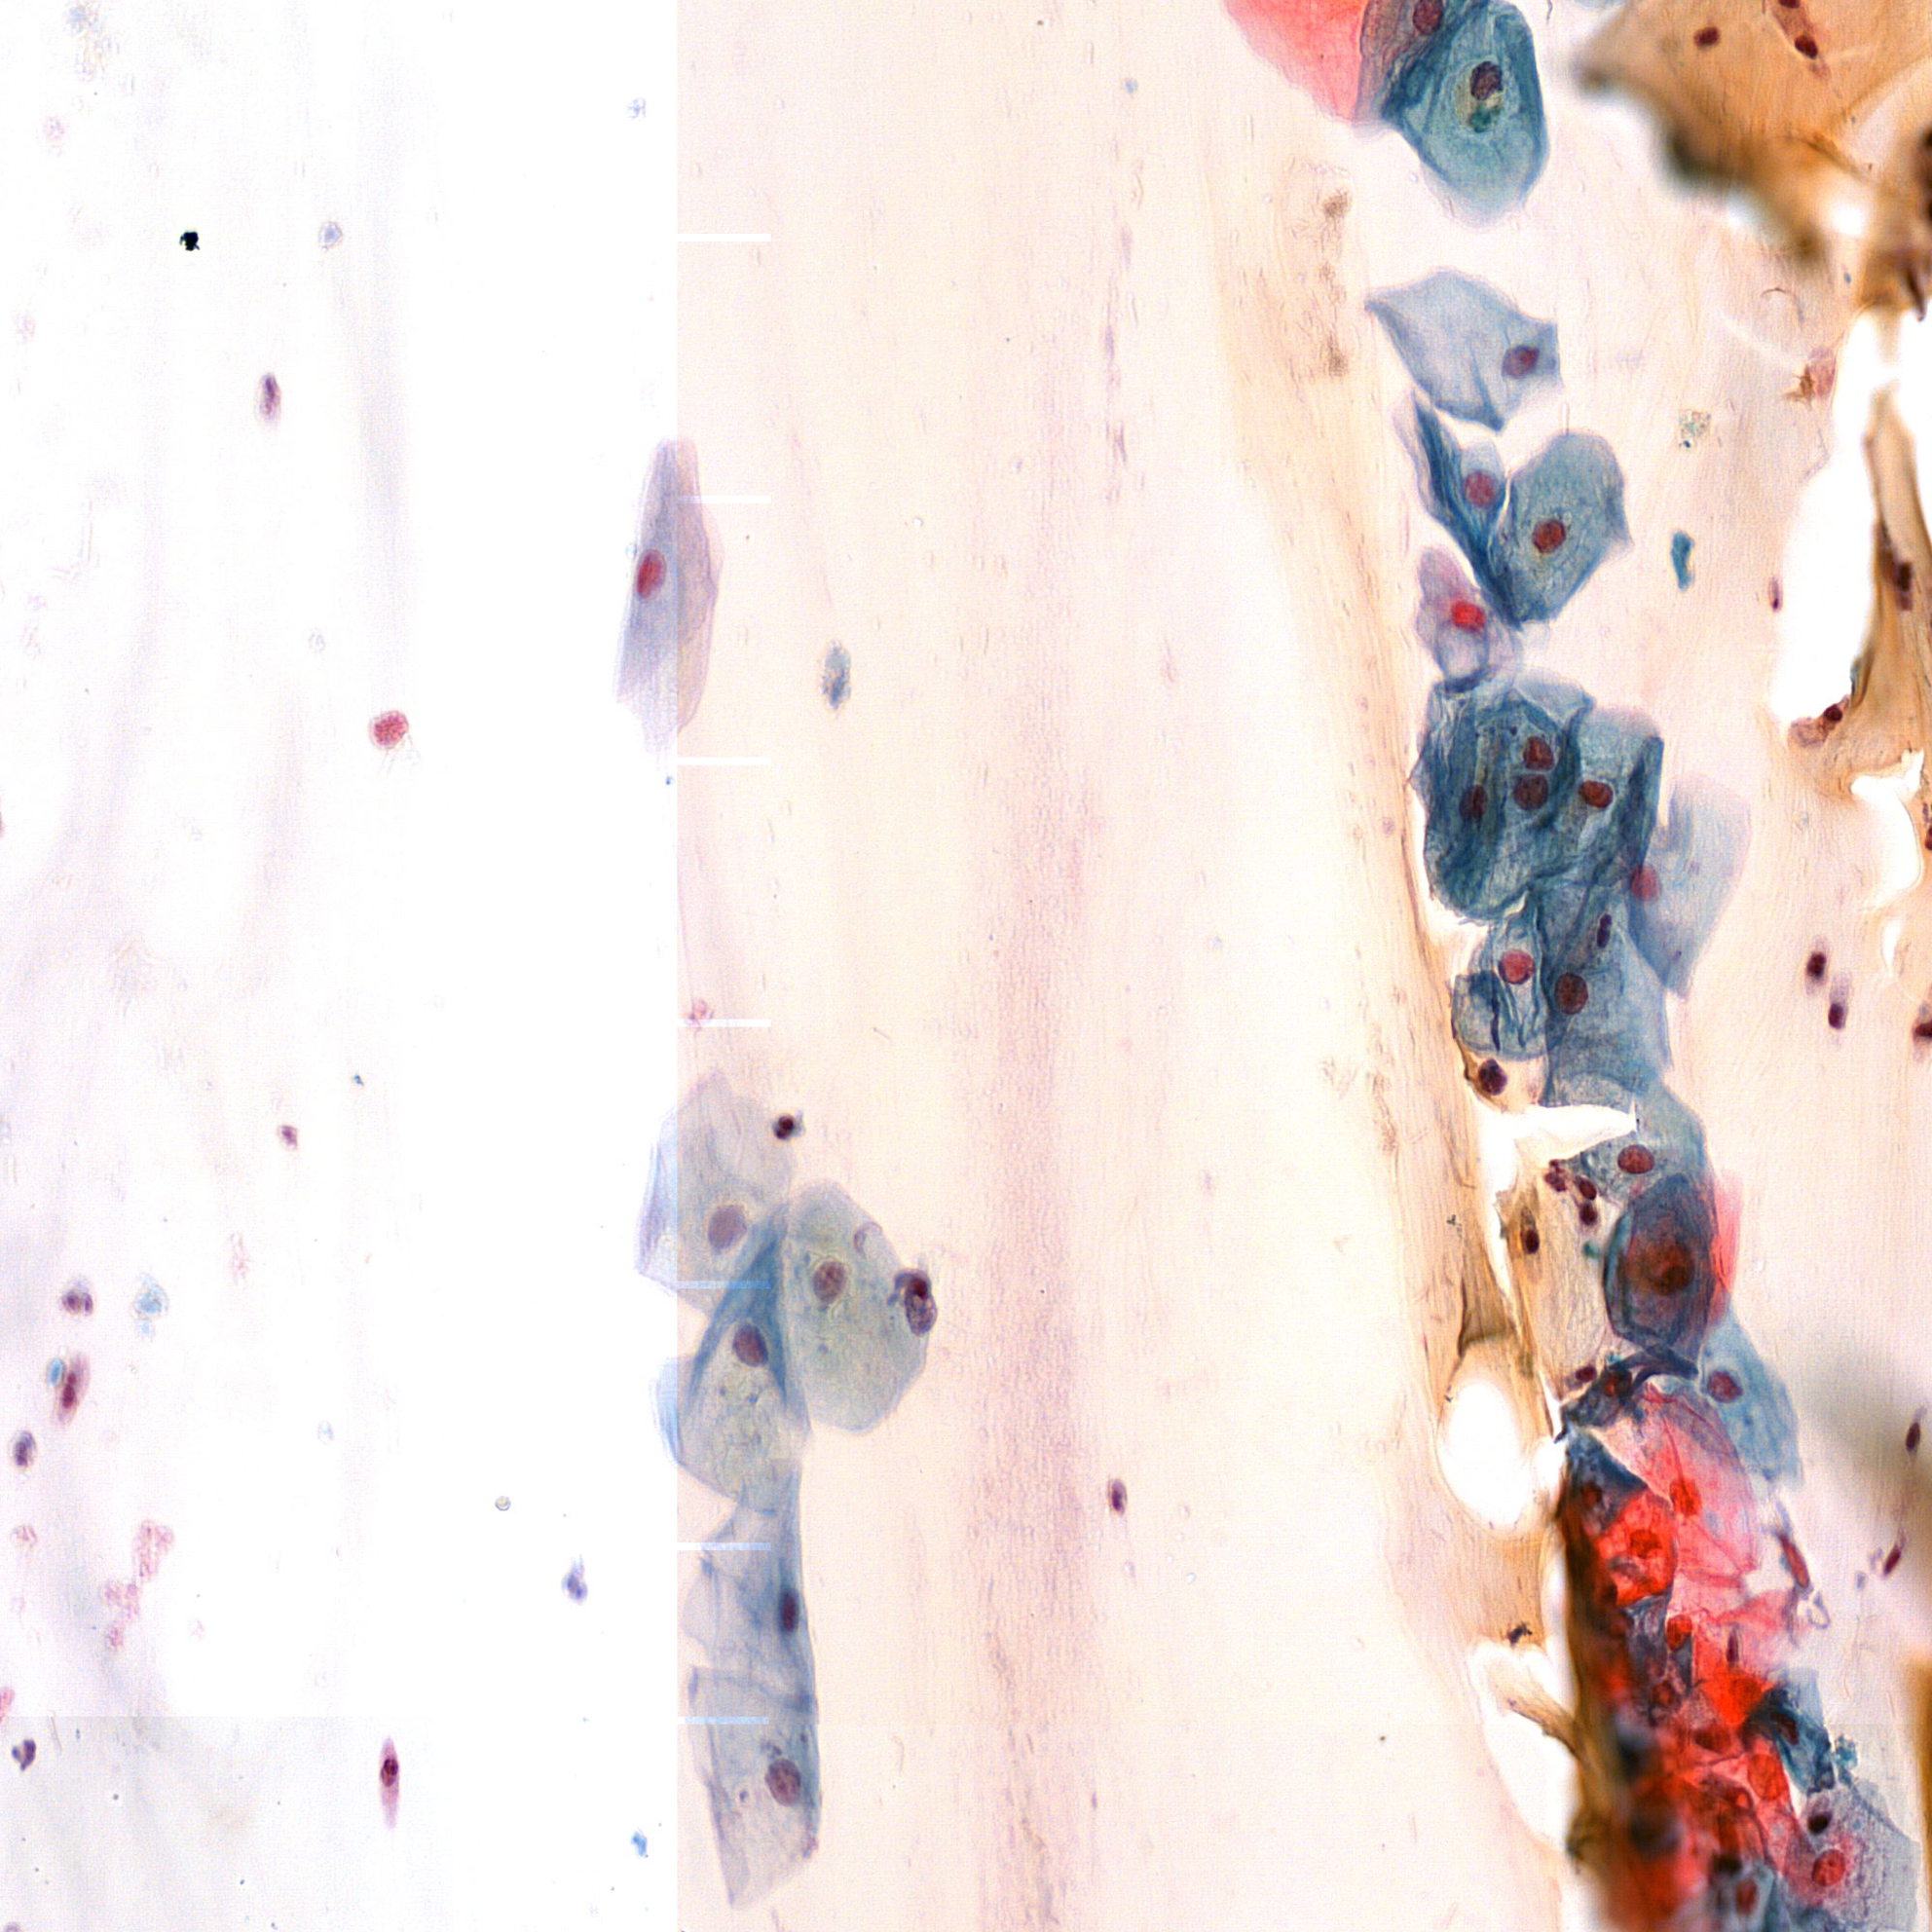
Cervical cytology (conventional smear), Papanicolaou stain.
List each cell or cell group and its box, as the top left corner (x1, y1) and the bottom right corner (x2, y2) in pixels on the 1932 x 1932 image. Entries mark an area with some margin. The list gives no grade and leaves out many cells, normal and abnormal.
Normal, NILM at x1=1509, y1=1291, x2=1851, y2=1671